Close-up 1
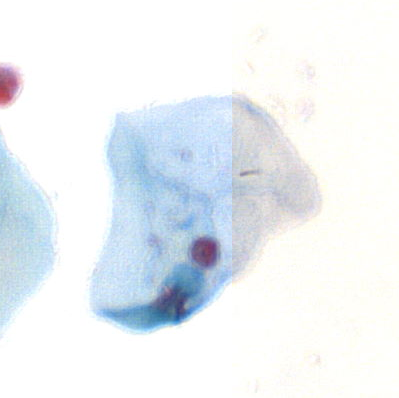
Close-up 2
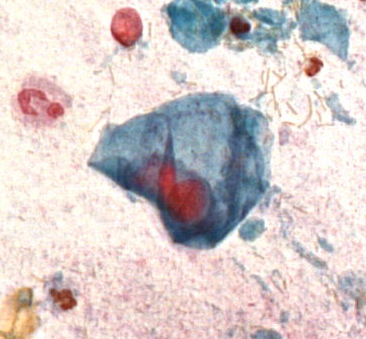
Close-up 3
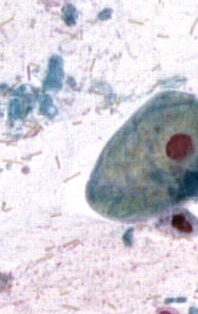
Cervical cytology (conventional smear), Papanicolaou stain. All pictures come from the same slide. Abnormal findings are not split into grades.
Close-up 1: normal, NILM
Close-up 2: normal, NILM
Close-up 3: normal, NILM